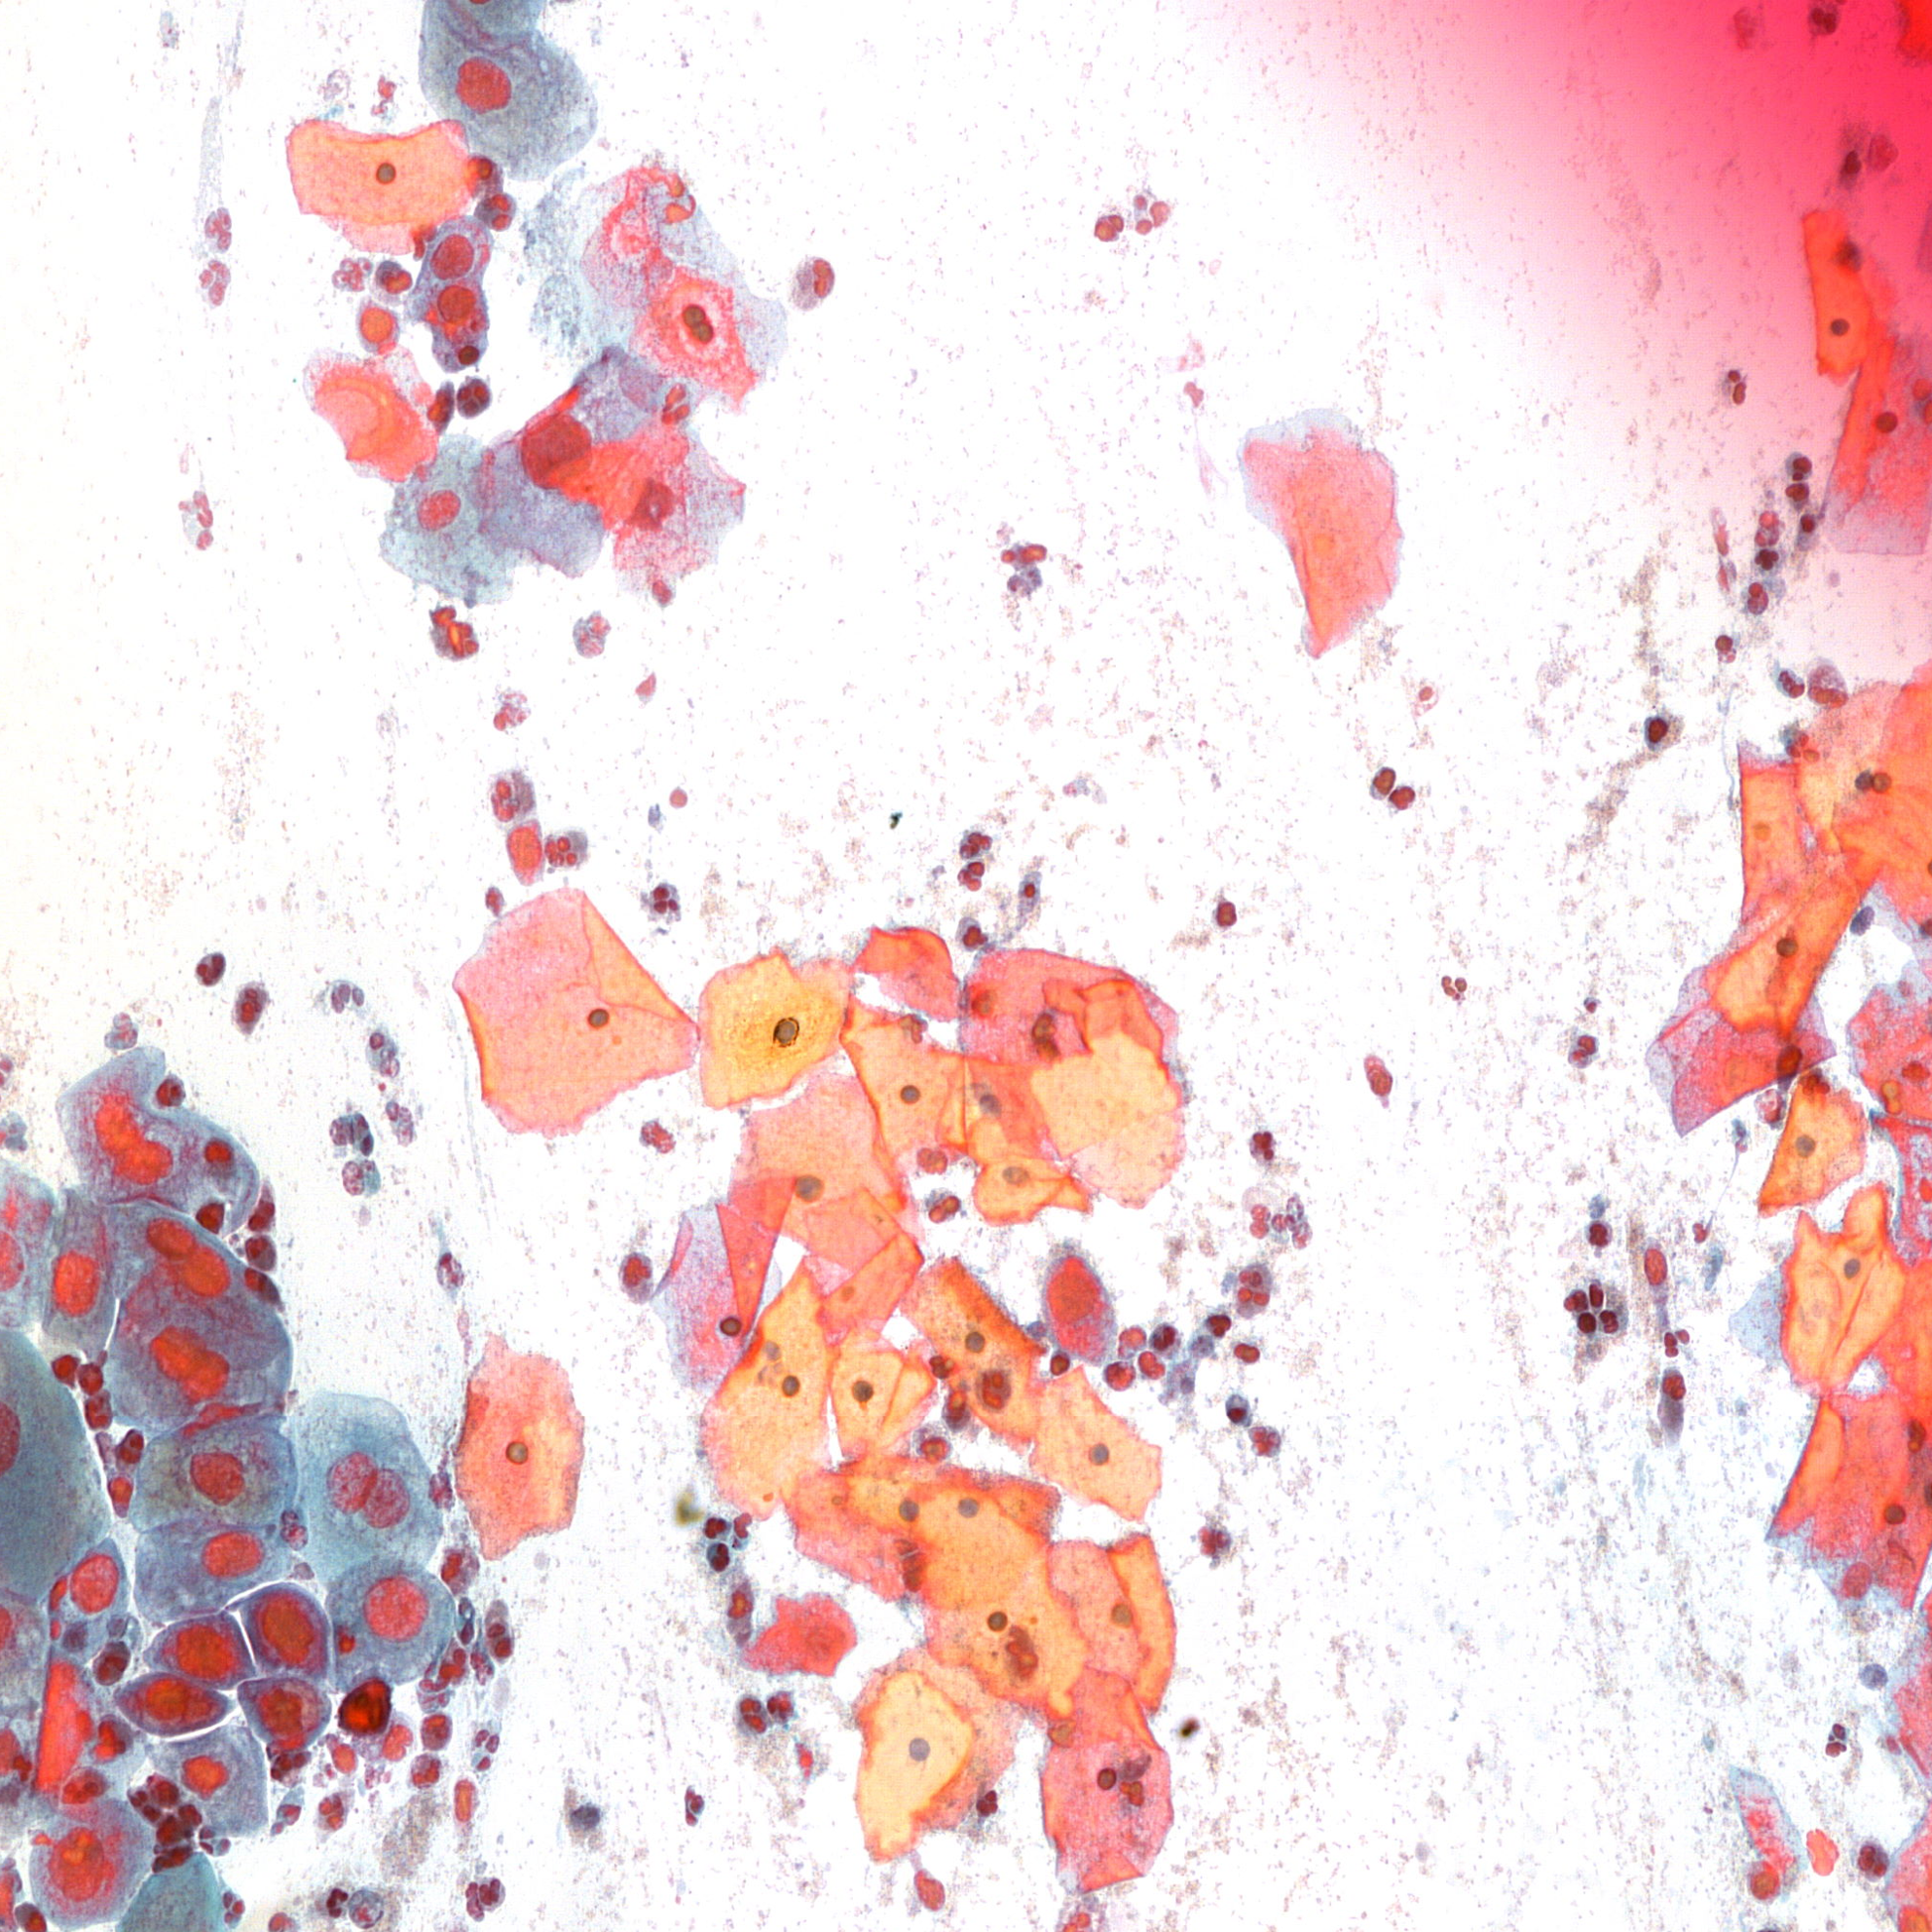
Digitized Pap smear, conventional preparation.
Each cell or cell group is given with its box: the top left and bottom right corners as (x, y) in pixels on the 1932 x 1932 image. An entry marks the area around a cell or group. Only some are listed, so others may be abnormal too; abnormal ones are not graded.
Abnormal epithelial cells: (0, 959), (279, 1278); (230, 1316), (482, 1571); (0, 1809), (135, 1932)
Negative for intraepithelial lesion or malignancy (NILM): (938, 1451), (1277, 1932)